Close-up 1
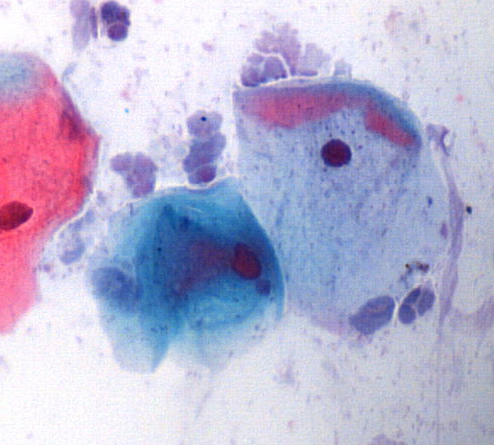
Conventional Pap smear, Papanicolaou stain, scanned with a 20x objective.
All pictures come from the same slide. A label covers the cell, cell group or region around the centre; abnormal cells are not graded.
{"screening_result": "normal cells (NILM)"}
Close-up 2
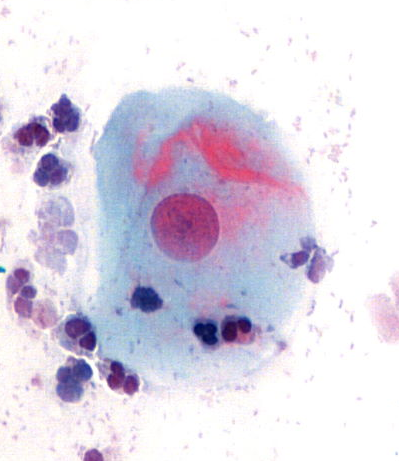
{"screening_result": "abnormal cells (epithelial cell abnormality)"}